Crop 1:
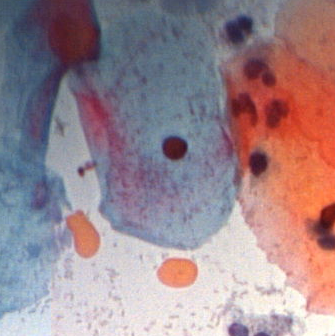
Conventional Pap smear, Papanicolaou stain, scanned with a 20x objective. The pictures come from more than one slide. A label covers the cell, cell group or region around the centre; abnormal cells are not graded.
Classified as no epithelial abnormality (NILM).
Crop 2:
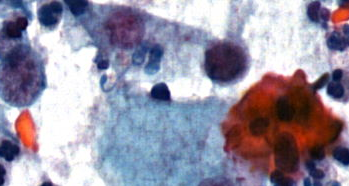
Interpretation: unsuitable for assessment.
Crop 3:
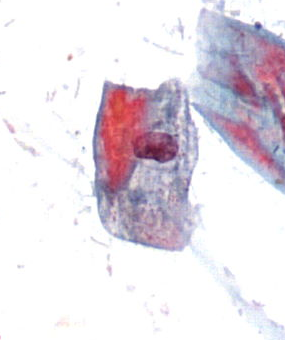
Interpretation: no epithelial abnormality (NILM).
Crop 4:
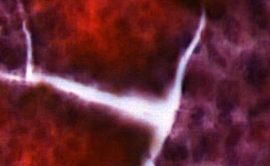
Classified as unsuitable for assessment.
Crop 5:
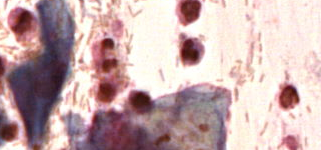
Read as unsuitable for assessment.
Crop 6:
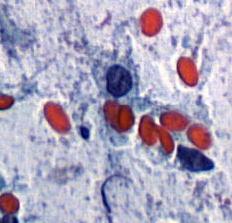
Interpretation: unsuitable for assessment.
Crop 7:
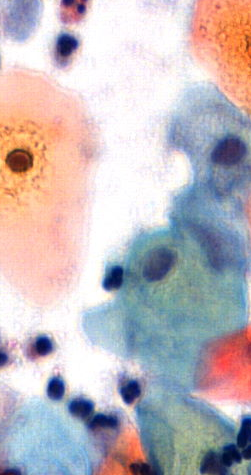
Interpretation: unsuitable for assessment.
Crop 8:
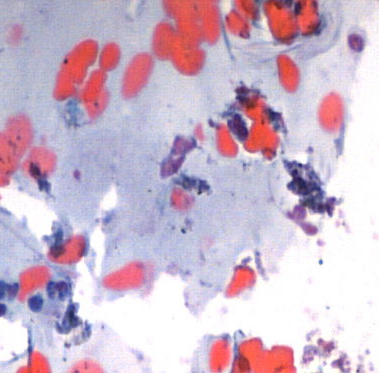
Interpretation: unsuitable for assessment.